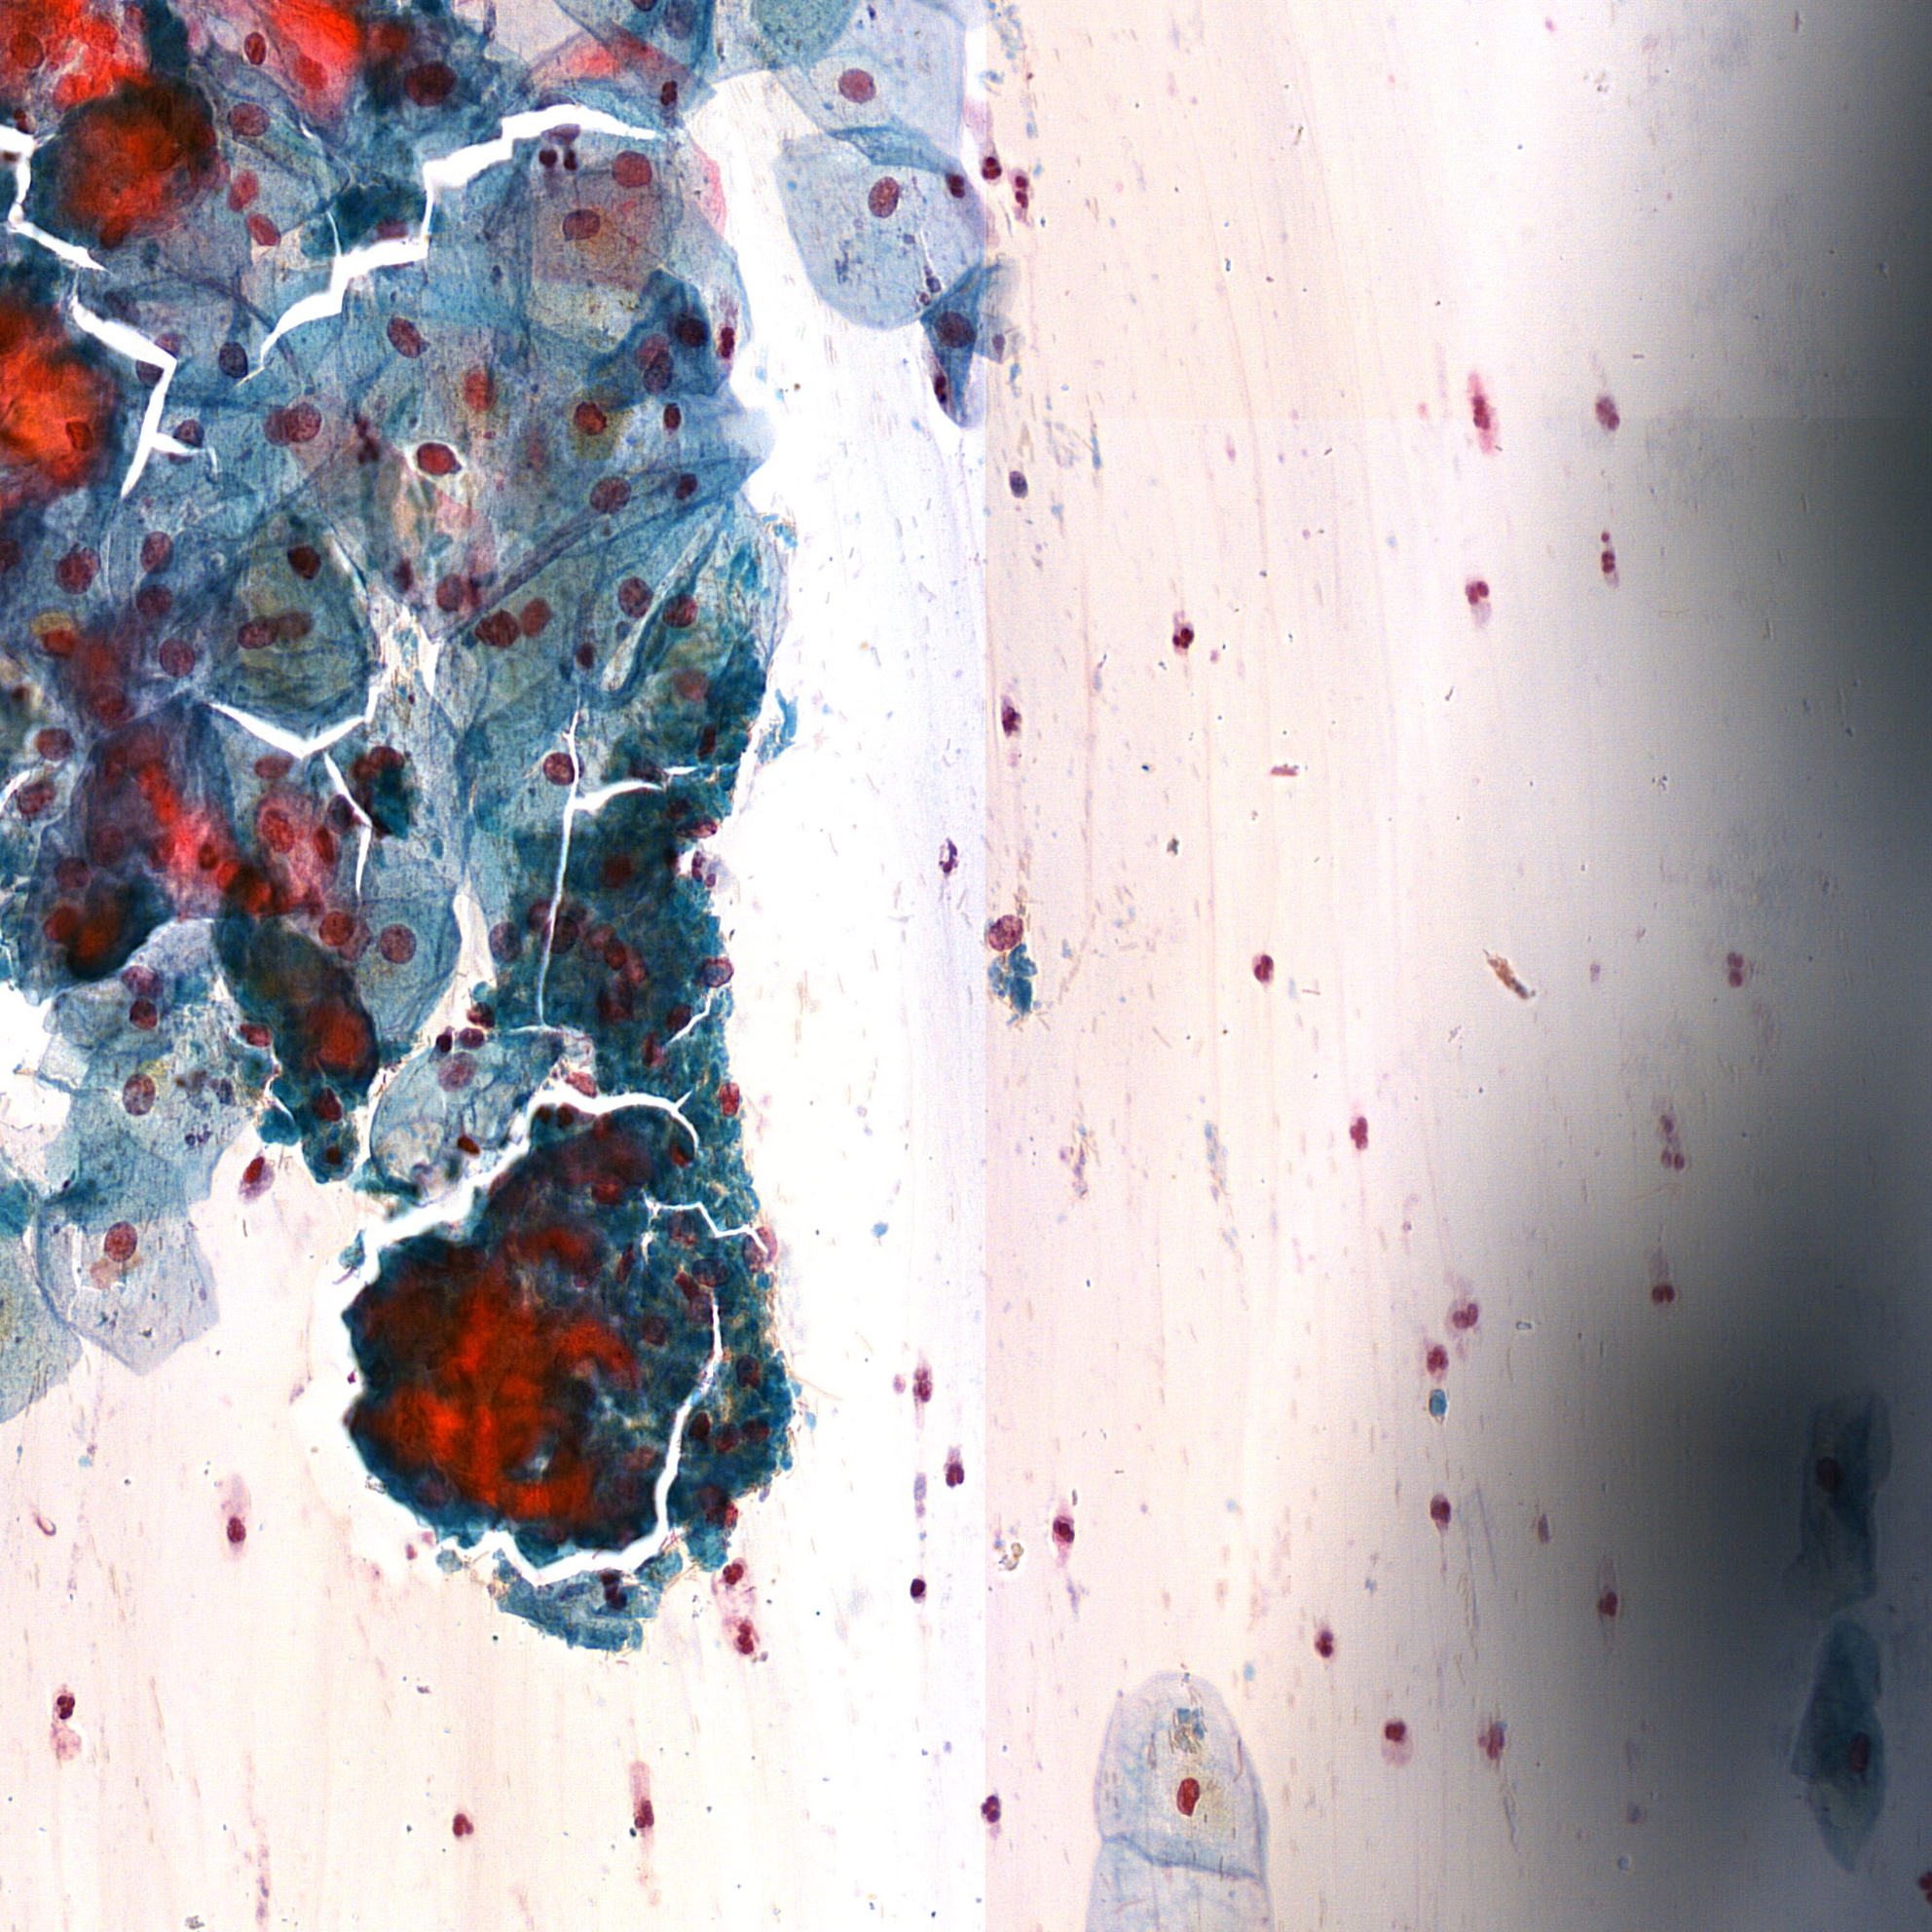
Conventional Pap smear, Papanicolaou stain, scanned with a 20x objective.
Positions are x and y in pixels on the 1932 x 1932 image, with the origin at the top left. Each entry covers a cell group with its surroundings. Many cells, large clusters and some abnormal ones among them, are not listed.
- x=893, y=160: normal cells (NILM)
- x=850, y=255: normal cells (NILM)
- x=71, y=392: normal cells (NILM)
- x=628, y=430: normal cells (NILM)
- x=310, y=659: normal cells (NILM)
- x=700, y=690: normal cells (NILM)